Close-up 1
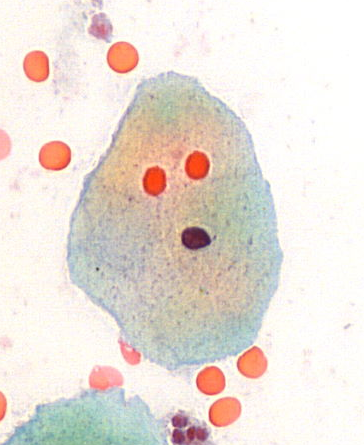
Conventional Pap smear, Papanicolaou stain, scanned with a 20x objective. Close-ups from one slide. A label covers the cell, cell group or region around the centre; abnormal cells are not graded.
Screening result: no epithelial abnormality (NILM)
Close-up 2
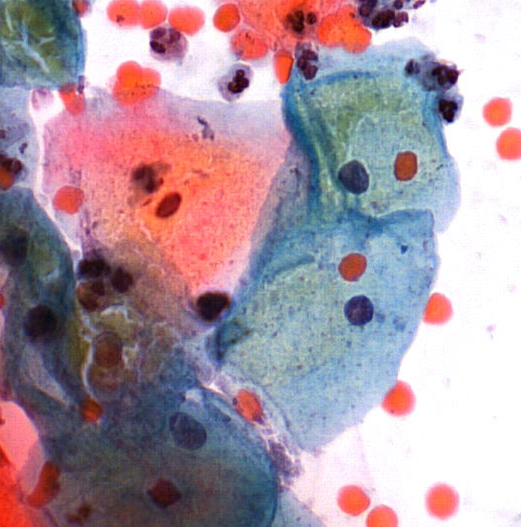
Screening result: no epithelial abnormality (NILM)